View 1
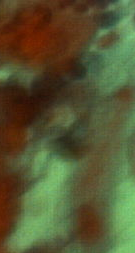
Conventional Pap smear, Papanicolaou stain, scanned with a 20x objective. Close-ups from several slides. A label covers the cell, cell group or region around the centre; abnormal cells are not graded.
Classified as not interpretable.
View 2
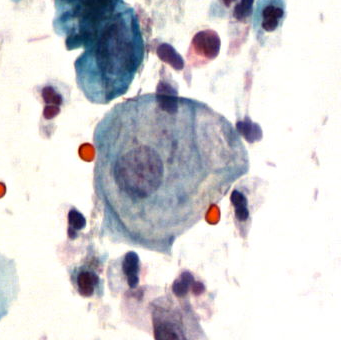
Interpretation: epithelial cell abnormality.
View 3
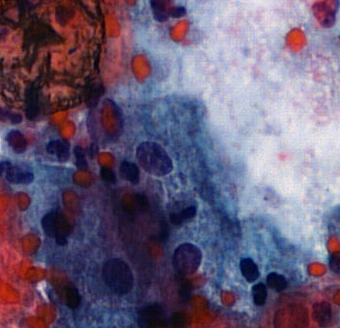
Seen here: no epithelial abnormality (NILM).
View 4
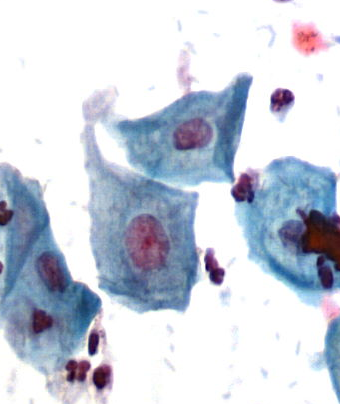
No epithelial abnormality (NILM).
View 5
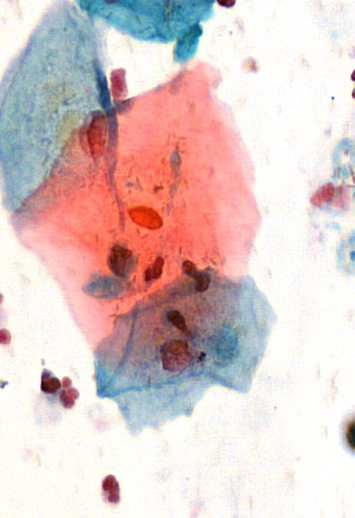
Seen here: no epithelial abnormality (NILM).
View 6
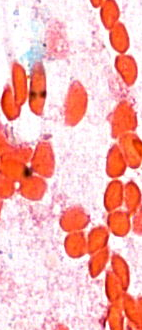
Not interpretable.